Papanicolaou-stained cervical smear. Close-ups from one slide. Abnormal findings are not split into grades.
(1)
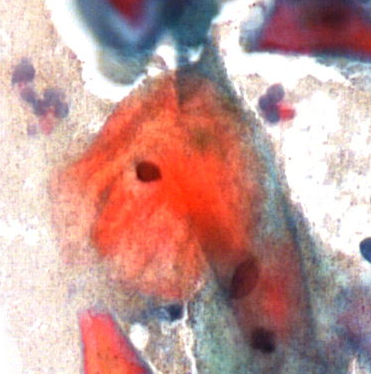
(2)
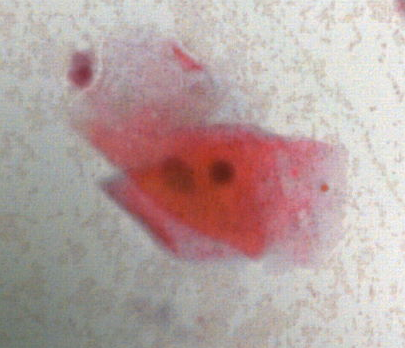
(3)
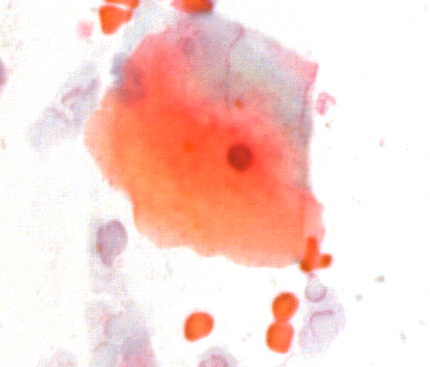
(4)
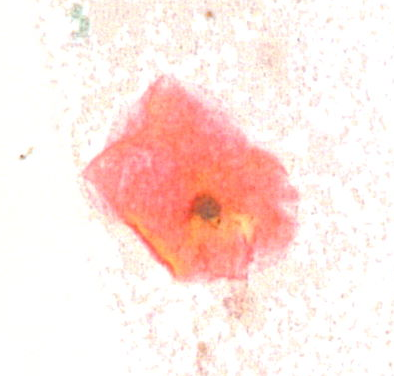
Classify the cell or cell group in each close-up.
Image 1: no epithelial abnormality (NILM)
Image 2: no epithelial abnormality (NILM)
Image 3: no epithelial abnormality (NILM)
Image 4: no epithelial abnormality (NILM)